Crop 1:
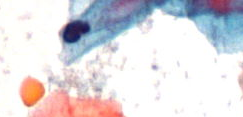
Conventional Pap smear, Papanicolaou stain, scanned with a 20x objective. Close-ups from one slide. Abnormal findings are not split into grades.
Screening result: not interpretable
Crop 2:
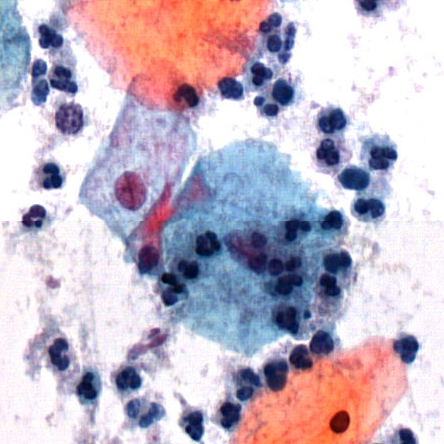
Screening result: no epithelial abnormality (NILM)
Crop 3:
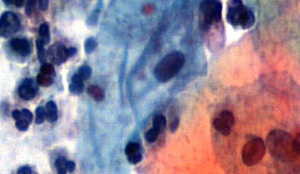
Screening result: no epithelial abnormality (NILM)
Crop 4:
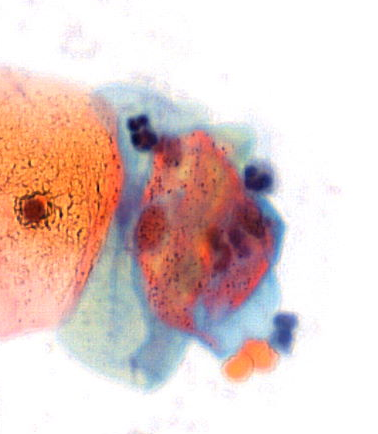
Screening result: not interpretable
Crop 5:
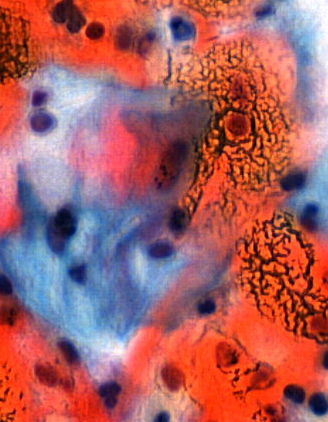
Screening result: not interpretable
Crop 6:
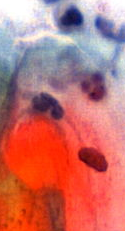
Screening result: not interpretable